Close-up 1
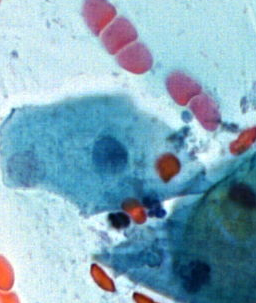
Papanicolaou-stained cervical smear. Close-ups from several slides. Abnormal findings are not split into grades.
Read as negative for intraepithelial lesion or malignancy (NILM).
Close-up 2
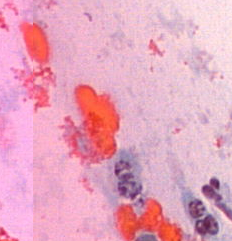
Not suitable for evaluation.
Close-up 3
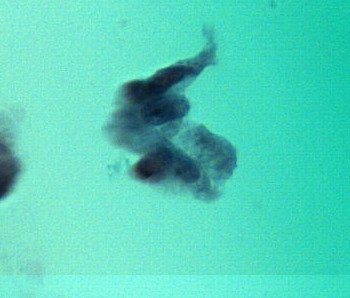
Read as negative for intraepithelial lesion or malignancy (NILM).
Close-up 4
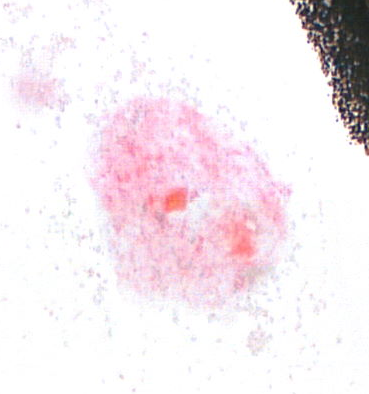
Classified as negative for intraepithelial lesion or malignancy (NILM).
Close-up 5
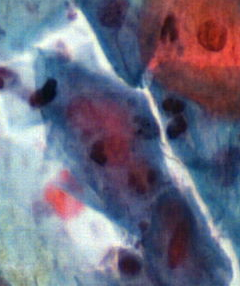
Abnormal cells (epithelial cell abnormality).